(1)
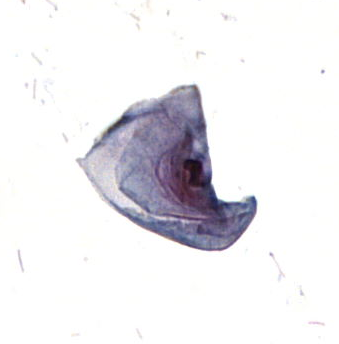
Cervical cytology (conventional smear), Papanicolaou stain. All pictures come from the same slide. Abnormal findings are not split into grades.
Screening result: abnormal cells (epithelial cell abnormality)
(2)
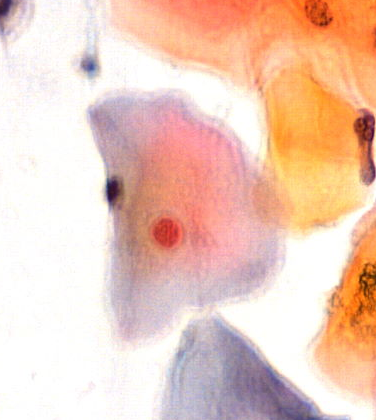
Screening result: unsuitable for assessment
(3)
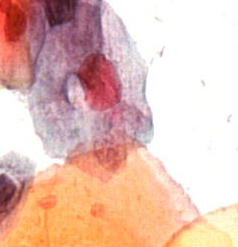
Screening result: abnormal cells (epithelial cell abnormality)
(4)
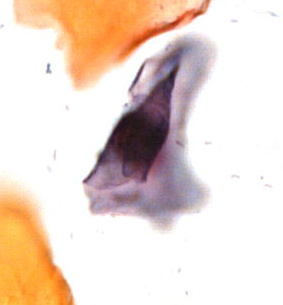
Screening result: abnormal cells (epithelial cell abnormality)
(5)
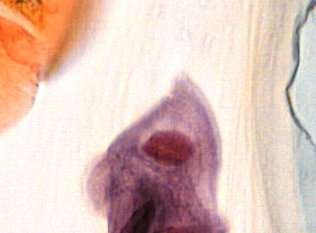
Screening result: abnormal cells (epithelial cell abnormality)